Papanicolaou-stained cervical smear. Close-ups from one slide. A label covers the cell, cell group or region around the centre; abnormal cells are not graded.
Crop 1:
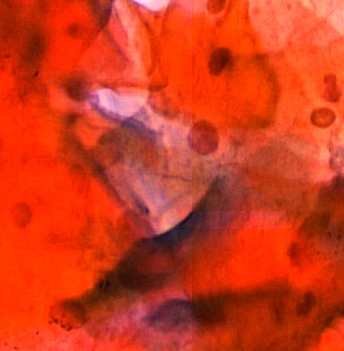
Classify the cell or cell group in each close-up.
Seen here: not interpretable.
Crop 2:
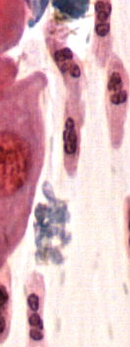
Not interpretable.
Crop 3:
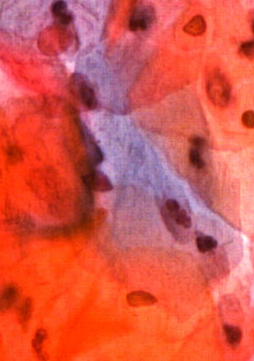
Classified as not interpretable.
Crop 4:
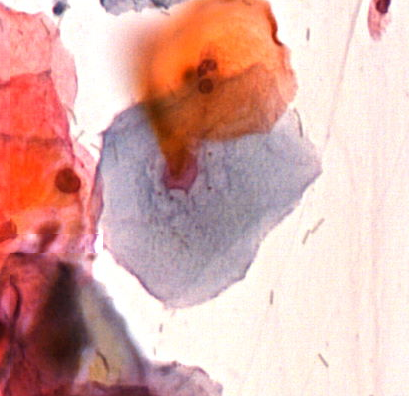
Read as normal, NILM.